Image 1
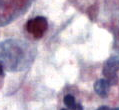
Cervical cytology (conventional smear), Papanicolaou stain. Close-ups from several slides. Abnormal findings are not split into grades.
Screening result: unsuitable for assessment
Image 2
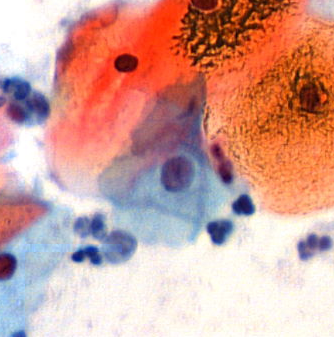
Screening result: unsuitable for assessment